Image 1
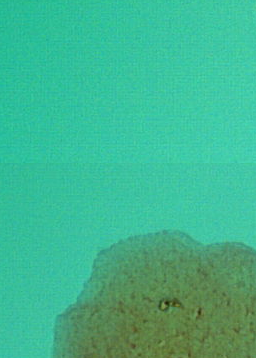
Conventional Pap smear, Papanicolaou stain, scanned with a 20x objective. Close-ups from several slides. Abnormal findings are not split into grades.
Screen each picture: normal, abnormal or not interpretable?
Seen here: unsuitable for assessment.
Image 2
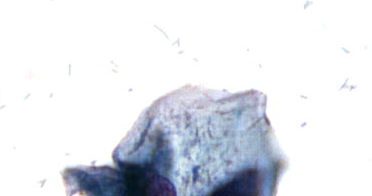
Classified as unsuitable for assessment.
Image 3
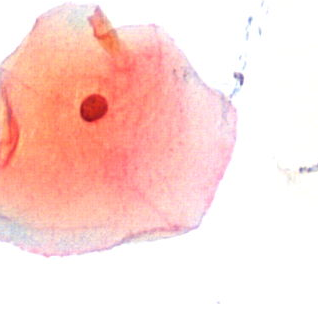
Read as no epithelial abnormality (NILM).
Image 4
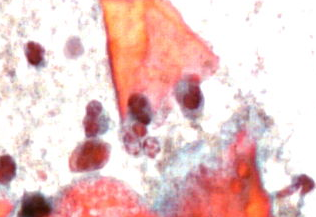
Read as unsuitable for assessment.
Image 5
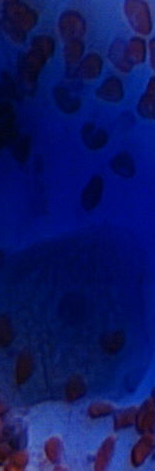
Read as unsuitable for assessment.
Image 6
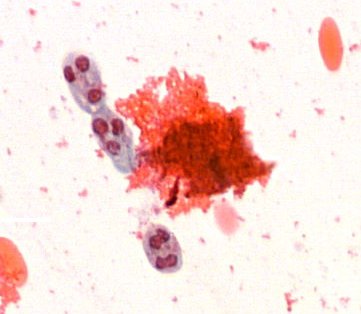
Seen here: unsuitable for assessment.